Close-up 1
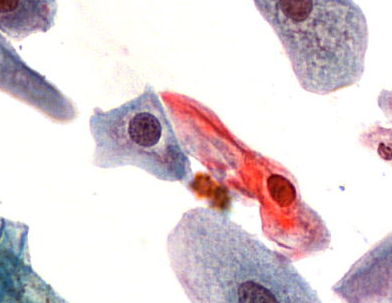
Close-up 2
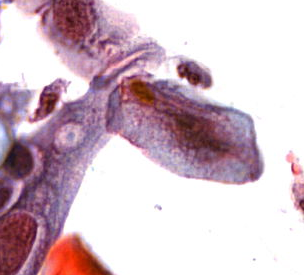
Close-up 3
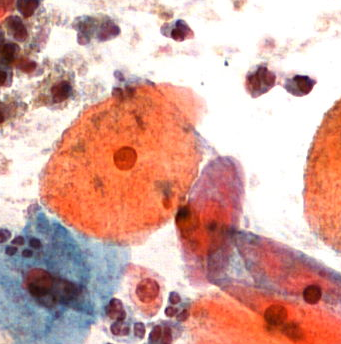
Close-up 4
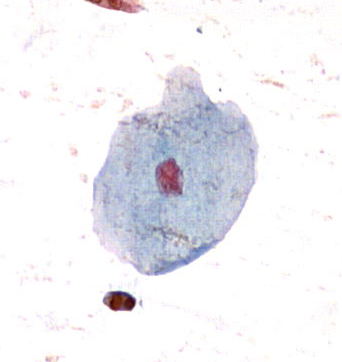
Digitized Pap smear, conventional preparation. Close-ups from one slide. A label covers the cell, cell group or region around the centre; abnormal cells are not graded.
Close-up 1: abnormal epithelial cells
Close-up 2: abnormal epithelial cells
Close-up 3: no epithelial abnormality (NILM)
Close-up 4: no epithelial abnormality (NILM)